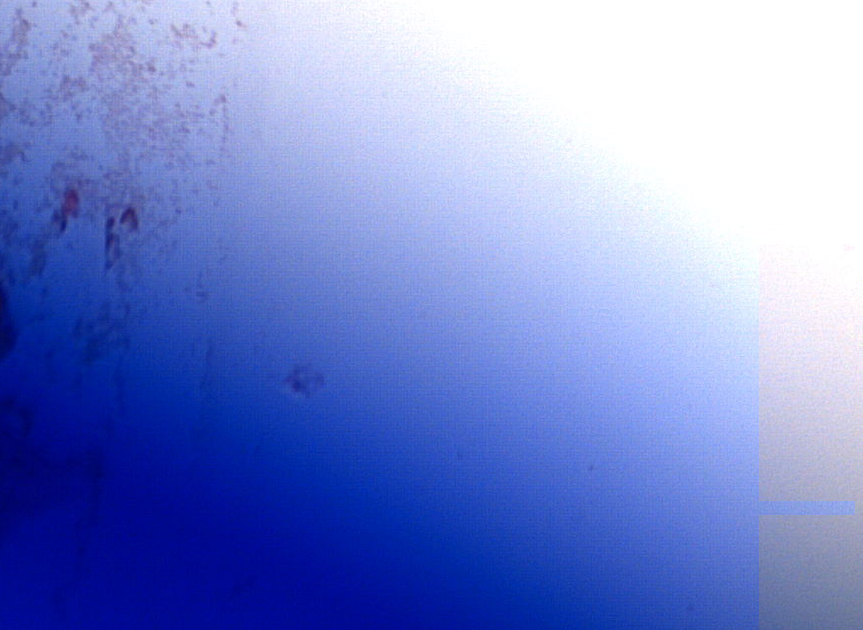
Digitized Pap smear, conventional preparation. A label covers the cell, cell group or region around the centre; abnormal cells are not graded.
Screening result: not interpretable